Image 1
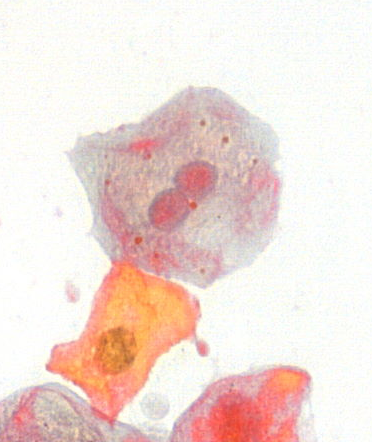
Digitized Pap smear, conventional preparation.
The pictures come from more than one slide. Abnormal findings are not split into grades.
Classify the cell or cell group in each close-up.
Read as epithelial cell abnormality.
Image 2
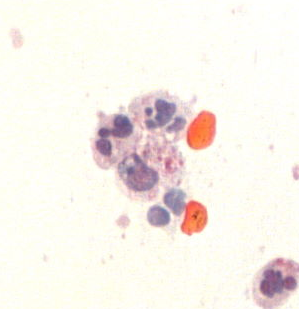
Seen here: not interpretable.
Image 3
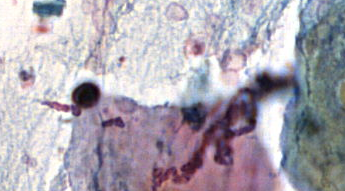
Classified as not interpretable.
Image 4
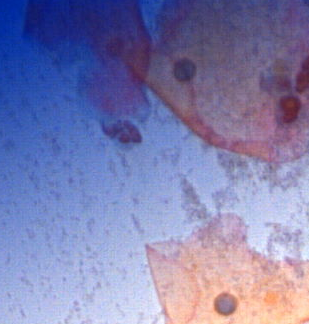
Interpretation: not interpretable.
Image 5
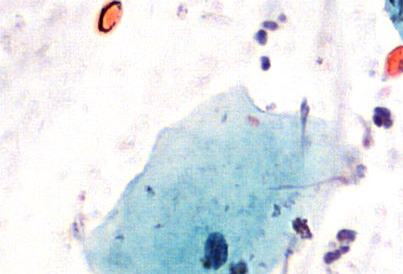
Classified as not interpretable.
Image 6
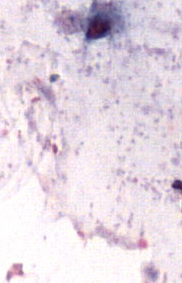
Interpretation: not interpretable.
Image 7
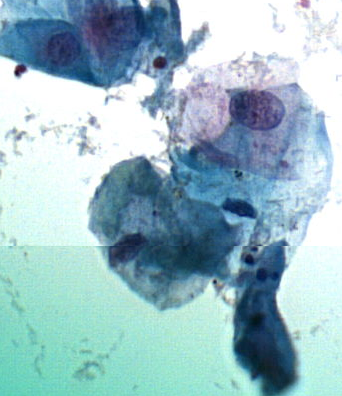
Read as normal cells (NILM).
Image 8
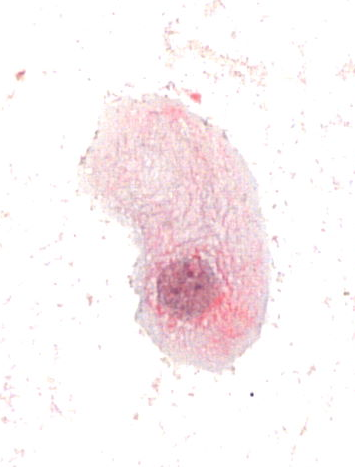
Seen here: not interpretable.